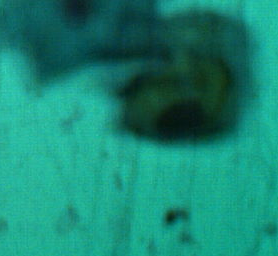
Digitized Pap smear, conventional preparation.
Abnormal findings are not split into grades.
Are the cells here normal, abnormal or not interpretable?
Interpretation: not suitable for evaluation.